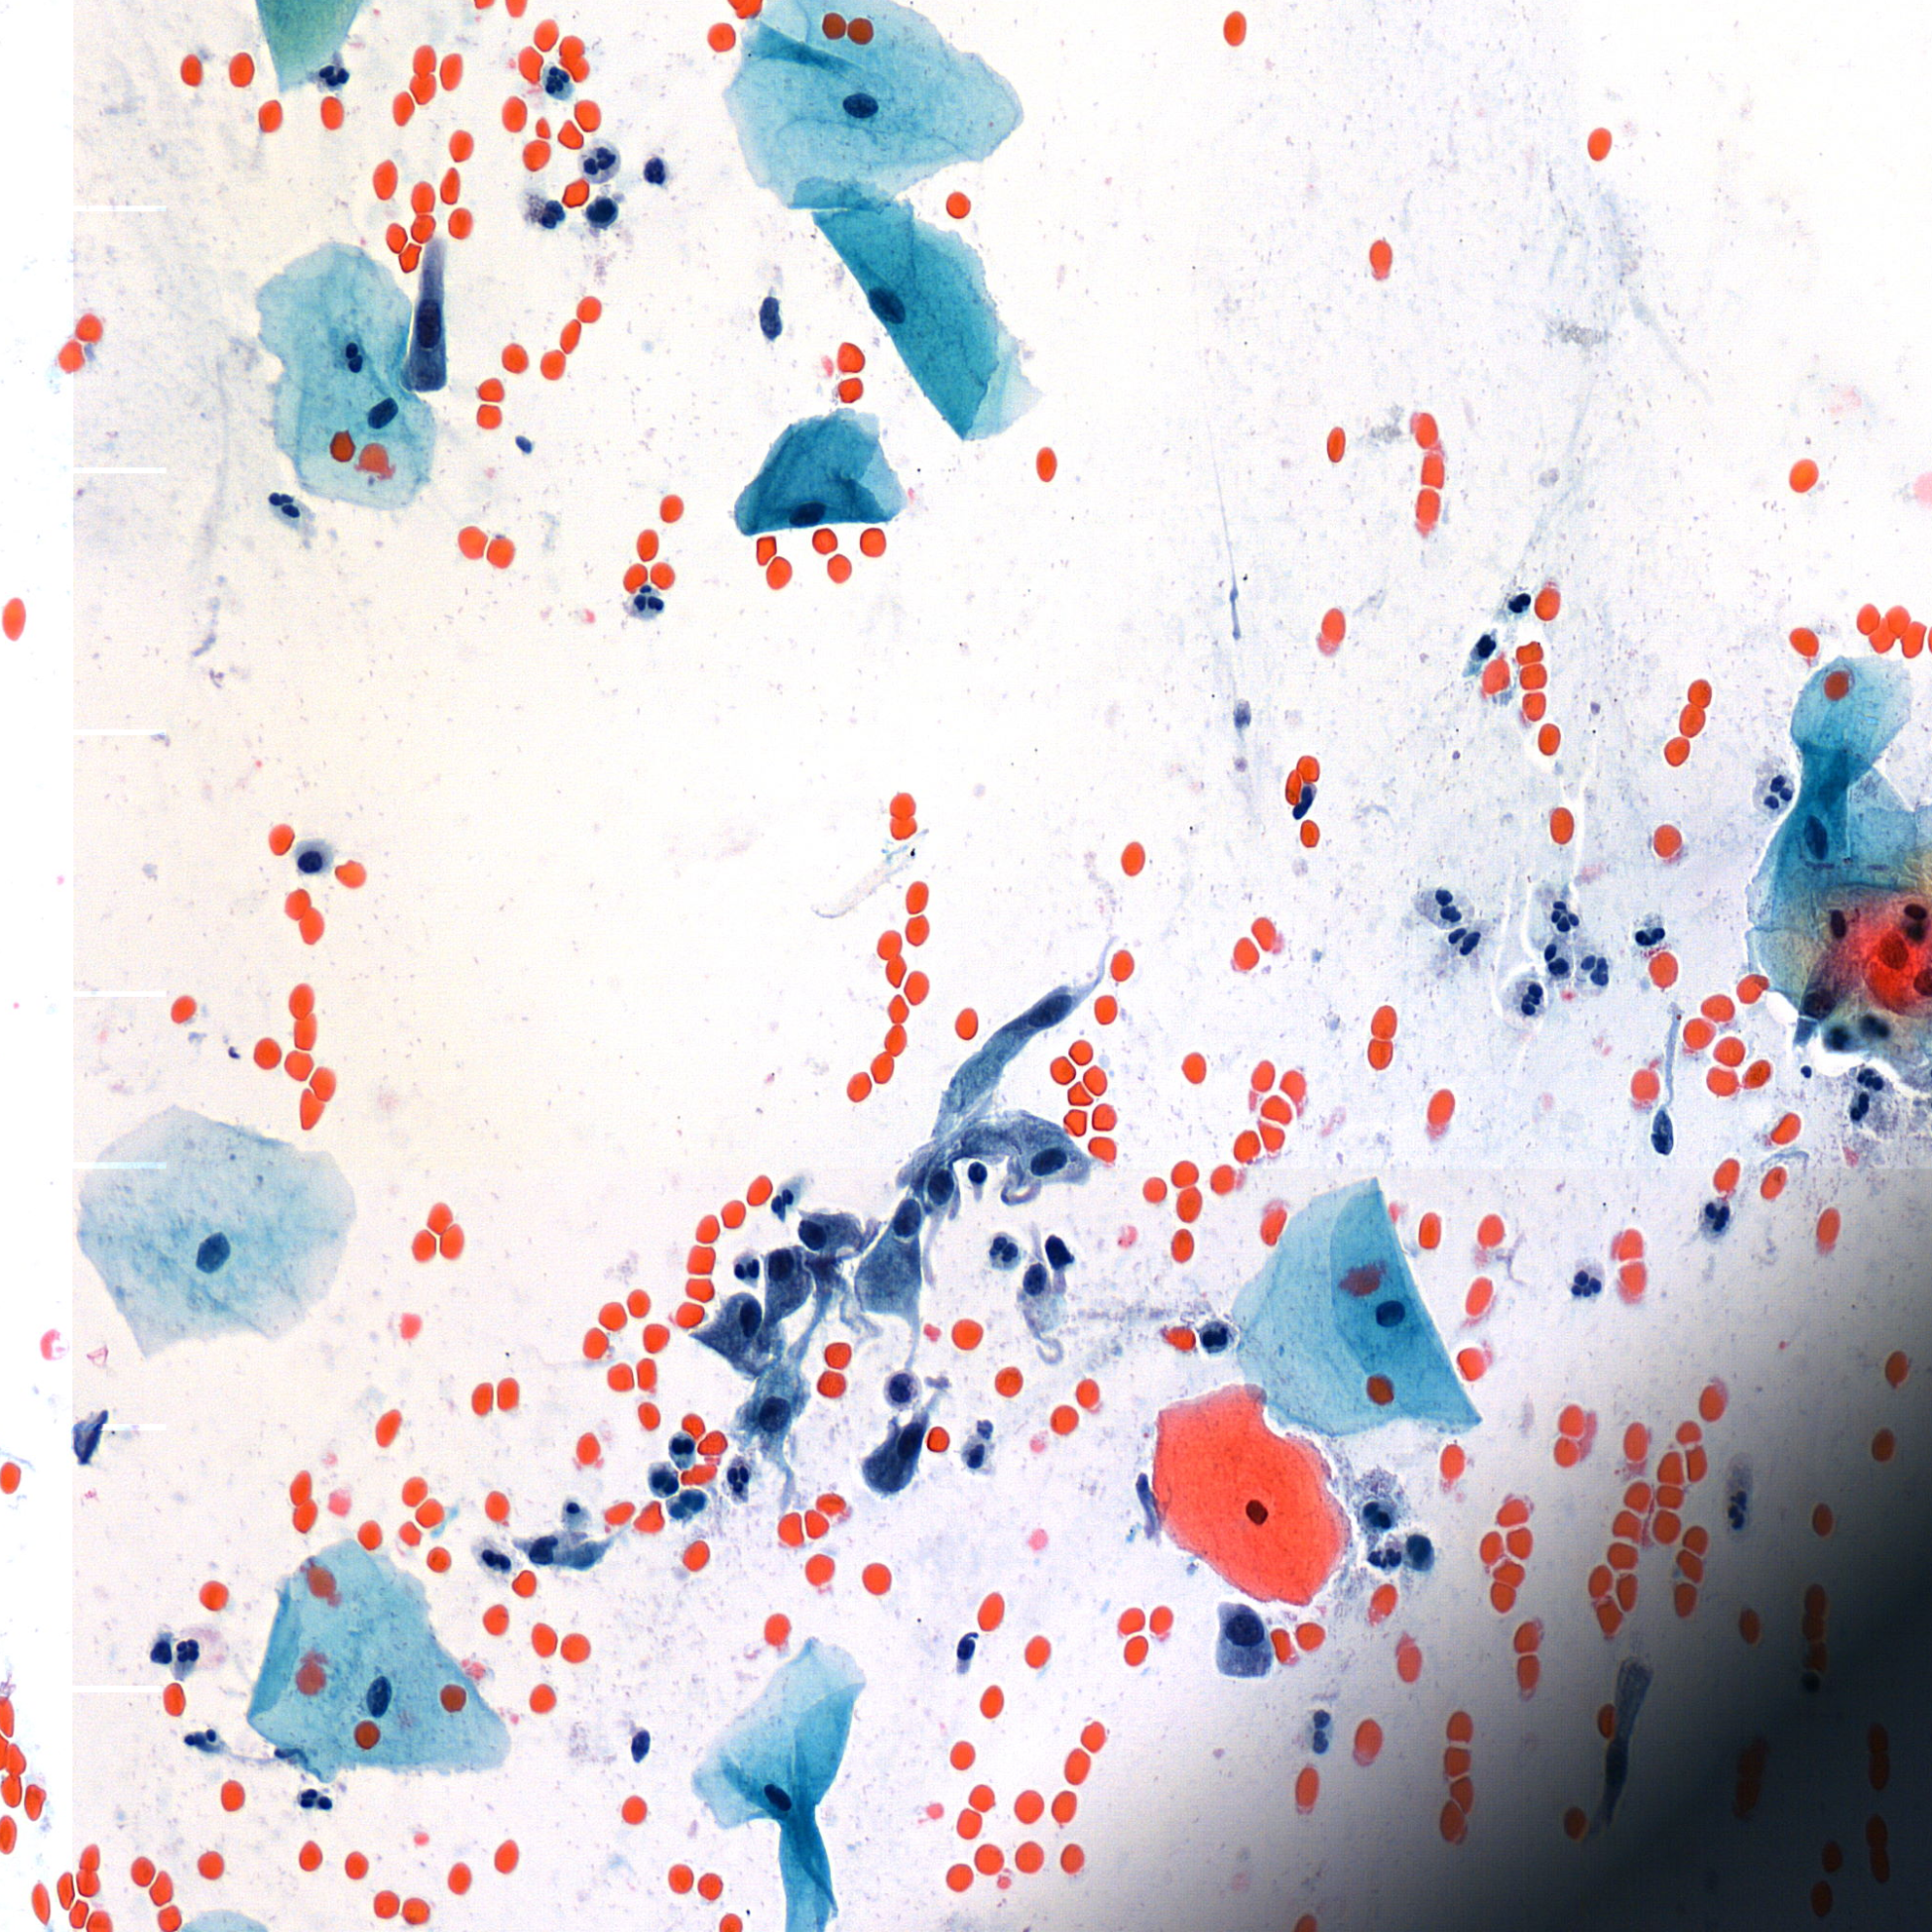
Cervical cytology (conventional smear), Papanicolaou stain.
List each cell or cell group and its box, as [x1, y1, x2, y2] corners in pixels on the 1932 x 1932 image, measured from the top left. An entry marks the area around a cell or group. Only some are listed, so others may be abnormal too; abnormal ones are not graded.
- [163, 0, 468, 185]: not suitable for evaluation